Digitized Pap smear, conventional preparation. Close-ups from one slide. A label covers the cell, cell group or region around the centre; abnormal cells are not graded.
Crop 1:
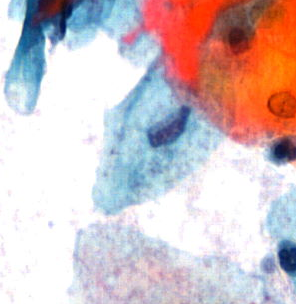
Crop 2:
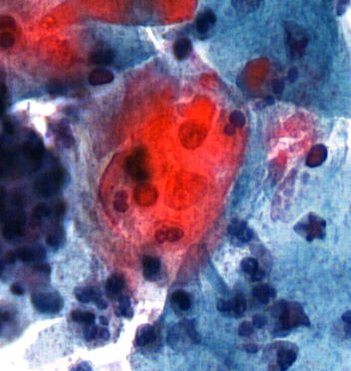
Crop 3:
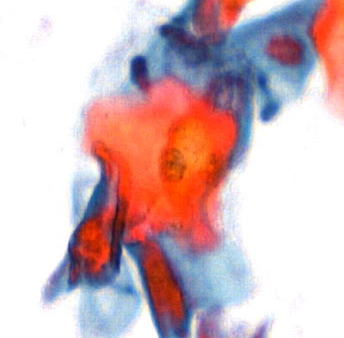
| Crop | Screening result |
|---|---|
| 1 | normal cells (NILM) |
| 2 | normal cells (NILM) |
| 3 | normal cells (NILM) |